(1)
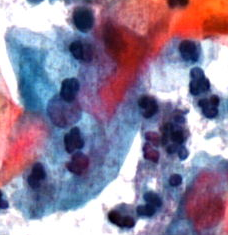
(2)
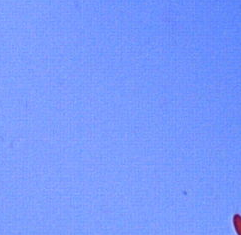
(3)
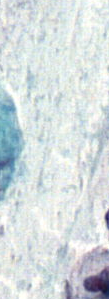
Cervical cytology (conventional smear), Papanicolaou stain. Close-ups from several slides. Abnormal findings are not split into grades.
Image 1: unsuitable for assessment
Image 2: unsuitable for assessment
Image 3: unsuitable for assessment